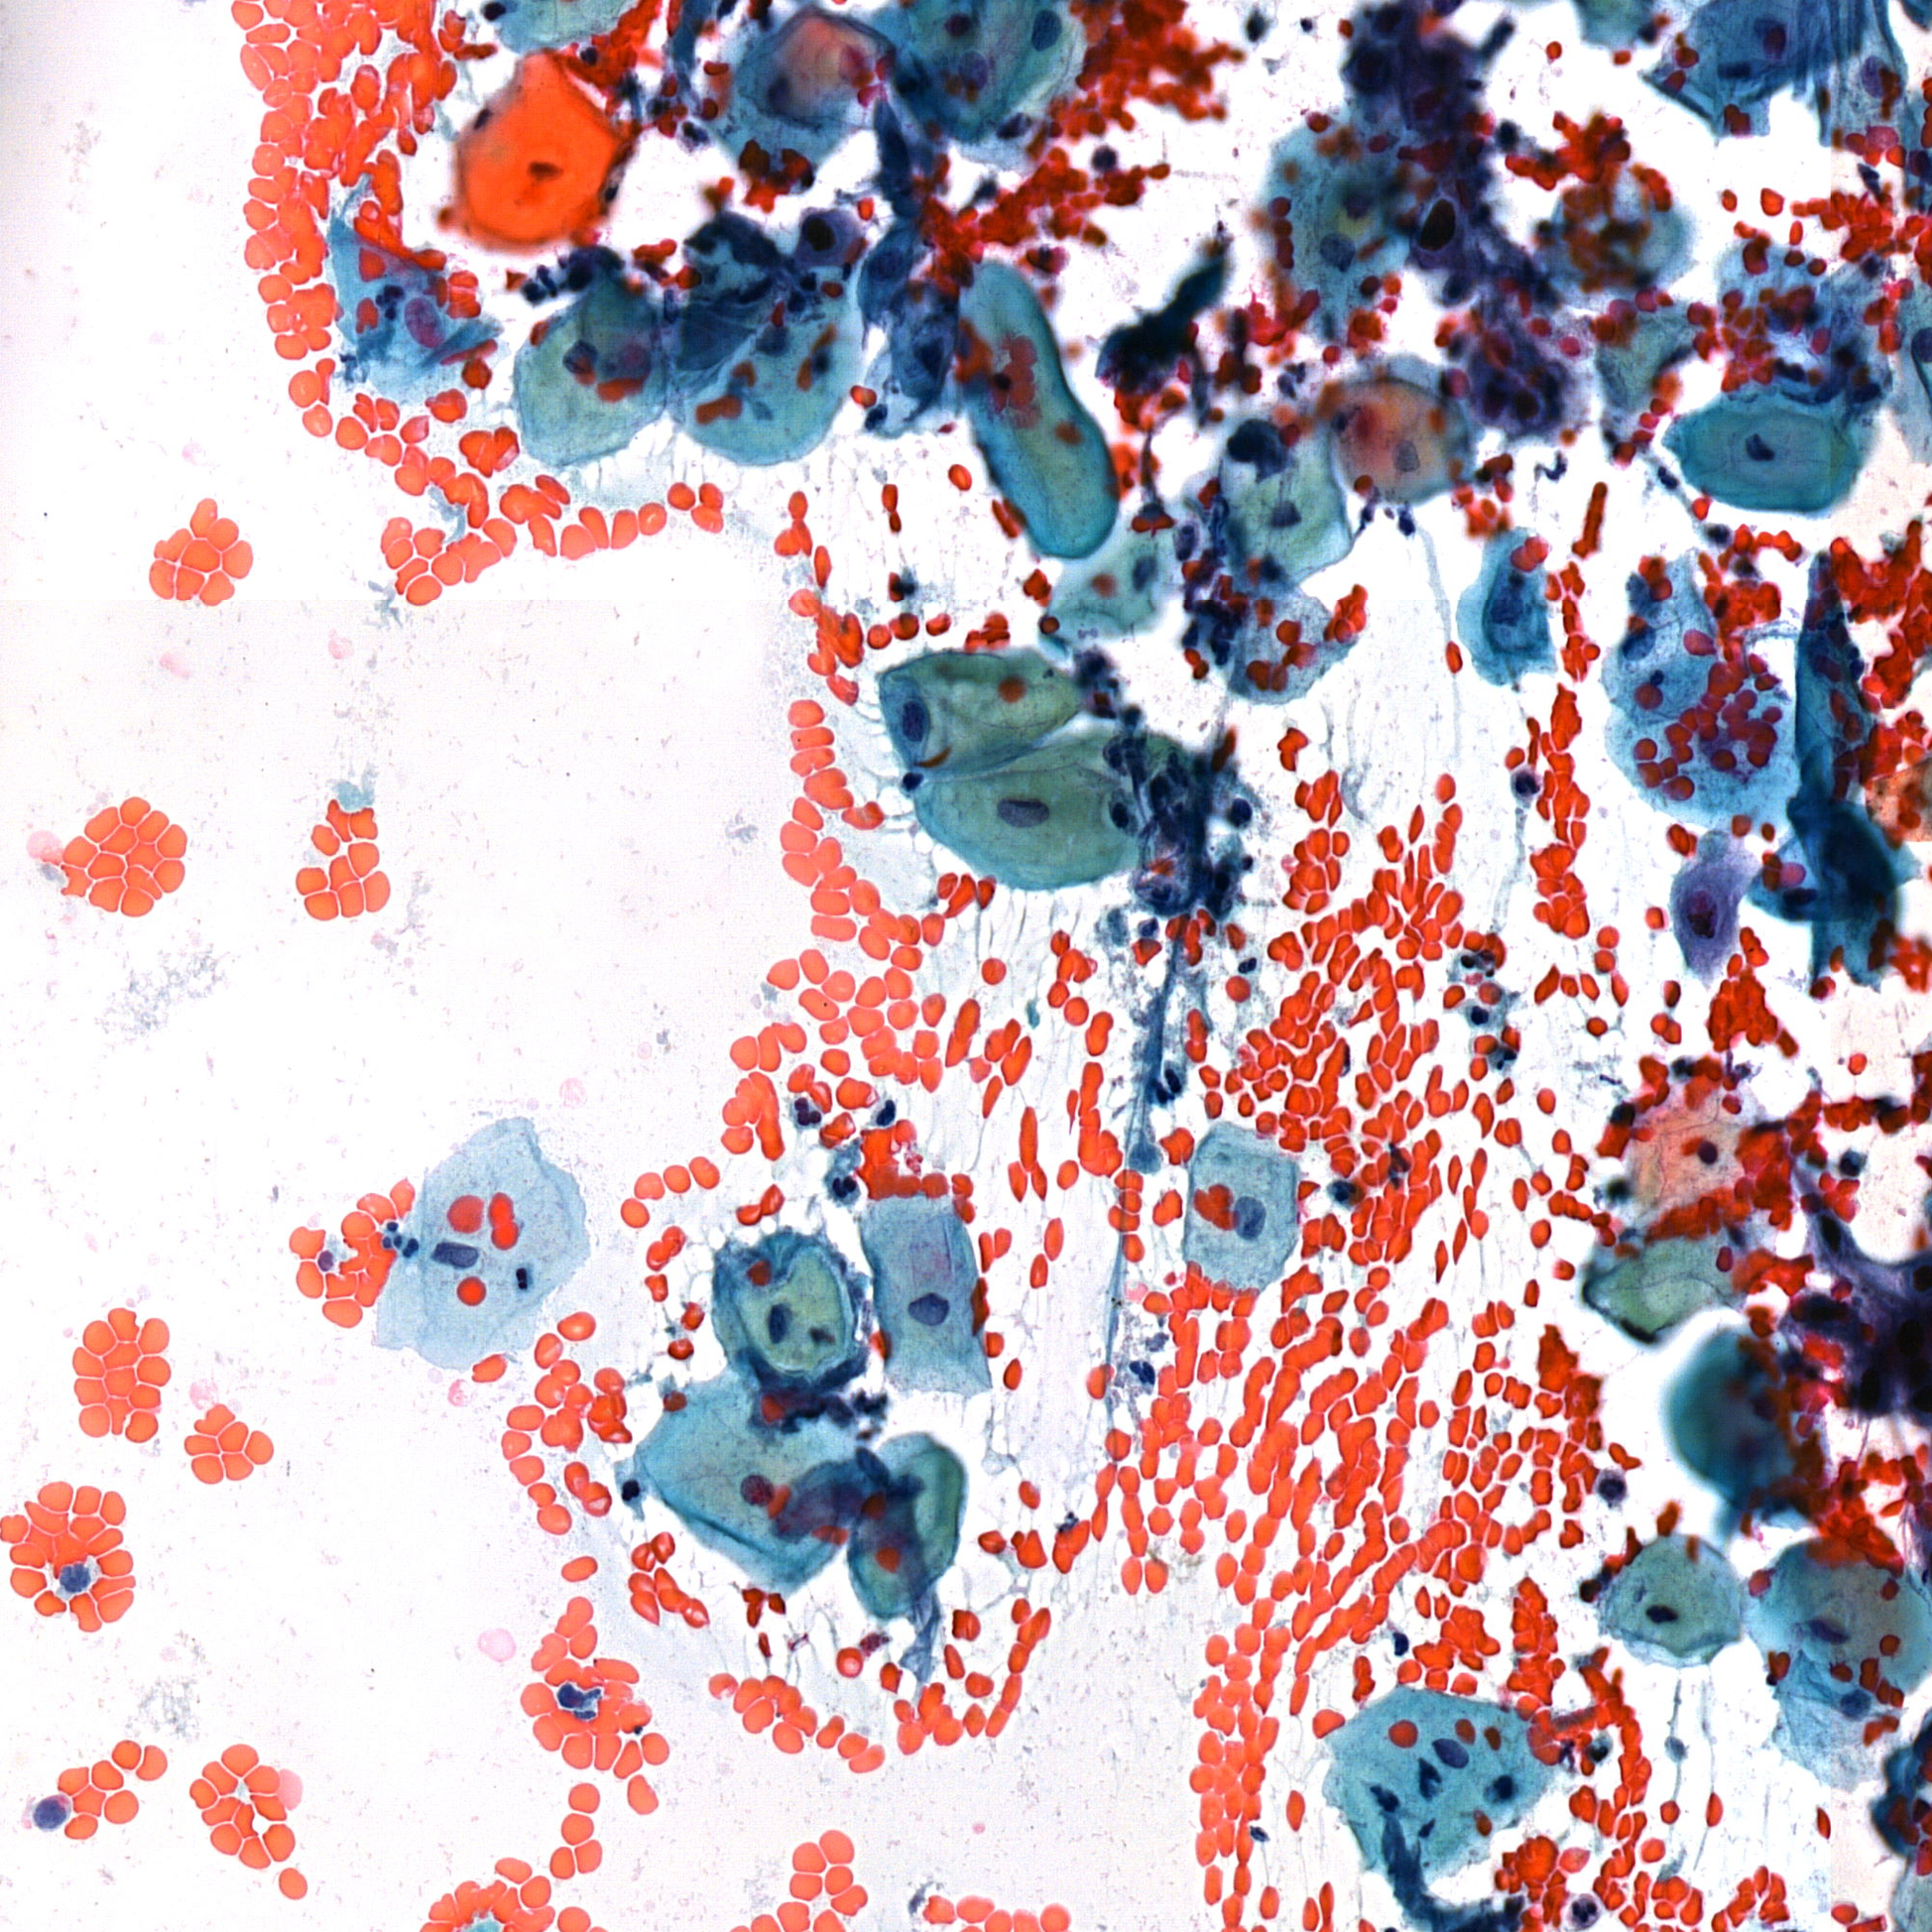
Papanicolaou-stained cervical smear.
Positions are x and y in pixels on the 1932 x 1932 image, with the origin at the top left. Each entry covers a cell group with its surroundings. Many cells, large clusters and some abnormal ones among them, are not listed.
No epithelial abnormality (NILM) at x=443, y=1241
No epithelial abnormality (NILM) at x=1644, y=1287
No epithelial abnormality (NILM) at x=1429, y=1765